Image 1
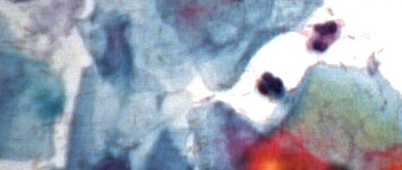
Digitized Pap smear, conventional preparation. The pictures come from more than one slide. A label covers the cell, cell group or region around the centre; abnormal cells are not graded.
{"screening_result": "not interpretable"}
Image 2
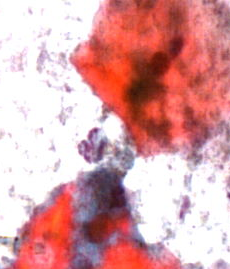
{"screening_result": "not interpretable"}
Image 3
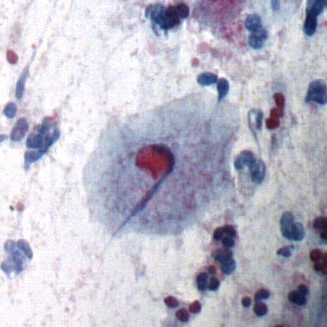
{"screening_result": "not interpretable"}
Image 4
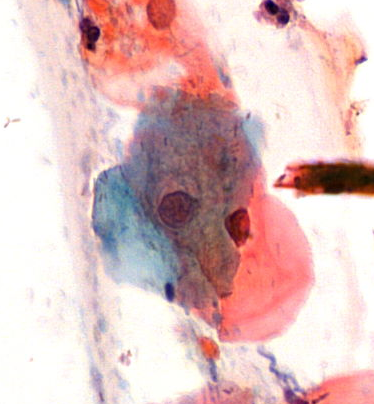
{"screening_result": "normal cells (NILM)"}
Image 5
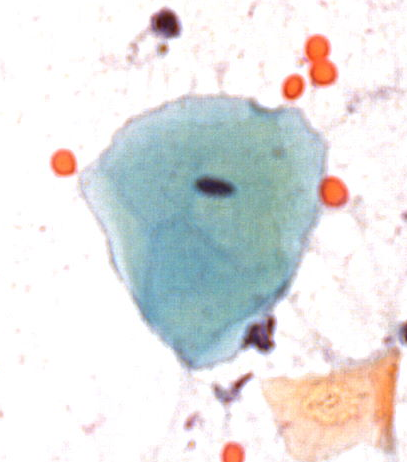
{"screening_result": "normal cells (NILM)"}
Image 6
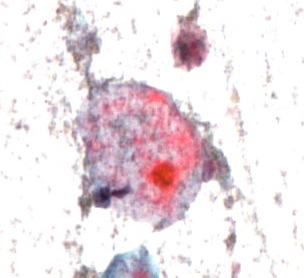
{"screening_result": "not interpretable"}